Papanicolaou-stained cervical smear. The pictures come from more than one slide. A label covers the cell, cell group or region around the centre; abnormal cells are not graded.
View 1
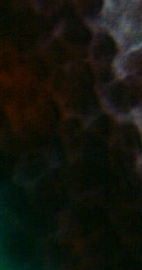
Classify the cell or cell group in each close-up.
Interpretation: not interpretable.
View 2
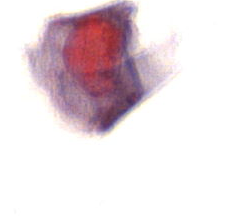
Seen here: epithelial cell abnormality.
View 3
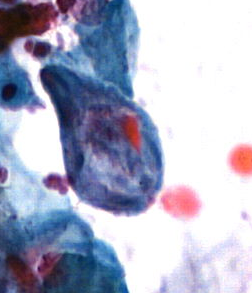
Classified as no epithelial abnormality (NILM).
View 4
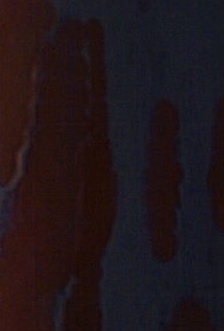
Seen here: not interpretable.